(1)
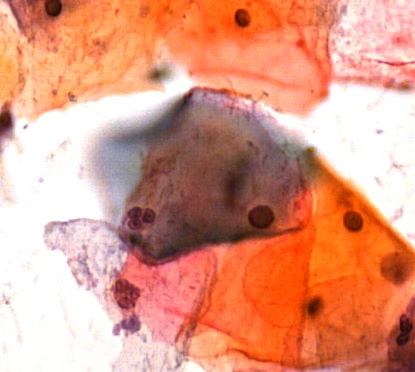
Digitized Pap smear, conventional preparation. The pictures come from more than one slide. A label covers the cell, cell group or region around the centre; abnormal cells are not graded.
Normal, NILM.
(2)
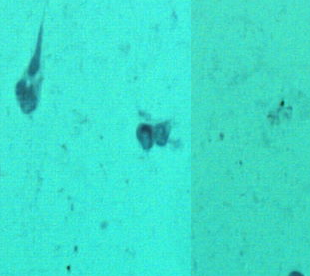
Read as not interpretable.
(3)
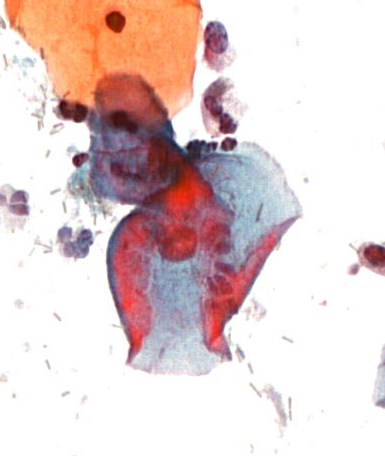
Read as normal, NILM.
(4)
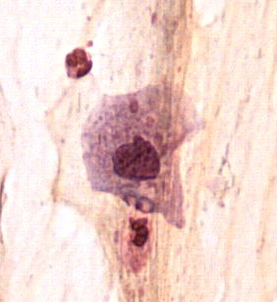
Interpretation: abnormal epithelial cells.